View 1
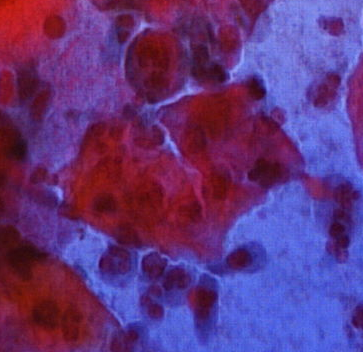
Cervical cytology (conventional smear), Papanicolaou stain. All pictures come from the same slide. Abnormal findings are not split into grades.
Screening result: unsuitable for assessment
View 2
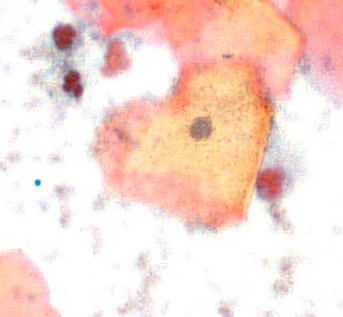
Screening result: no epithelial abnormality (NILM)
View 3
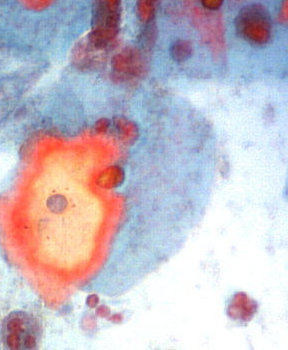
Screening result: no epithelial abnormality (NILM)